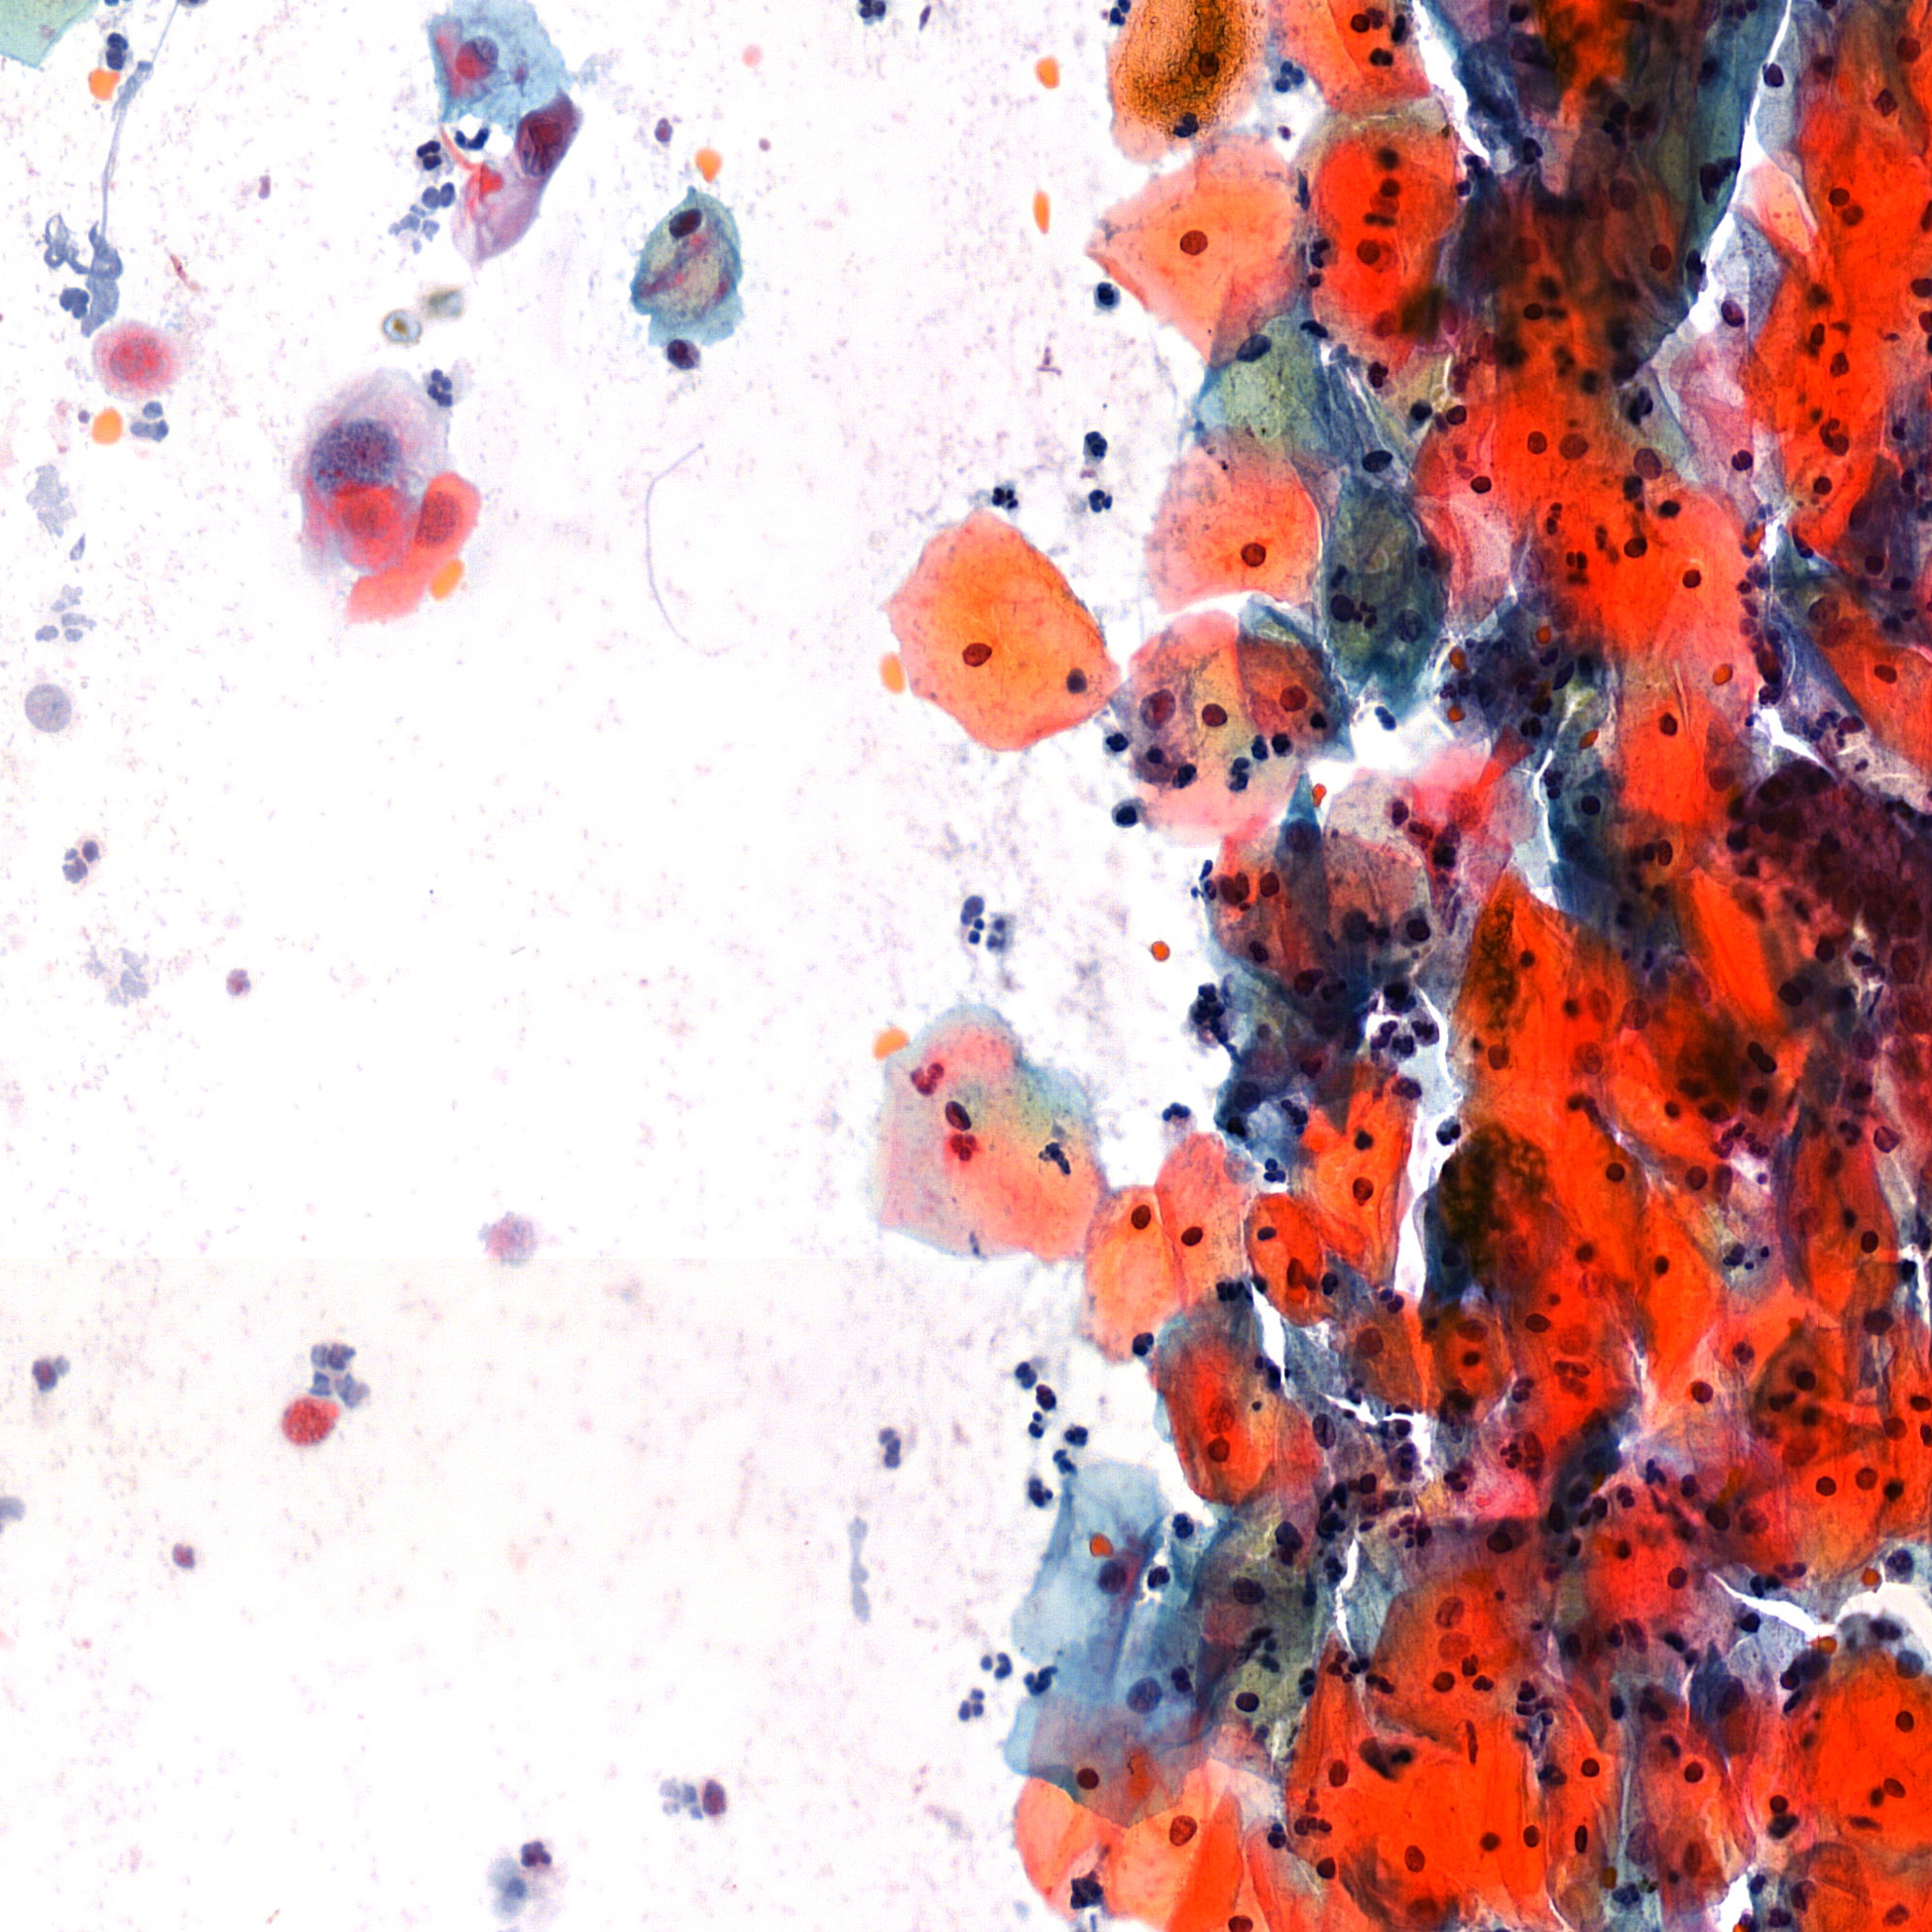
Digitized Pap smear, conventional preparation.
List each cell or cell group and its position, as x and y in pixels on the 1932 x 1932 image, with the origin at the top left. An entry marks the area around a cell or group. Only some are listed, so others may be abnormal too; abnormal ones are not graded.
- x=503, y=110: abnormal epithelial cells
- x=688, y=273: normal cells (NILM)
- x=1284, y=372: normal cells (NILM)
- x=379, y=471: not interpretable
- x=987, y=1127: normal cells (NILM)
- x=1636, y=1872: normal cells (NILM)